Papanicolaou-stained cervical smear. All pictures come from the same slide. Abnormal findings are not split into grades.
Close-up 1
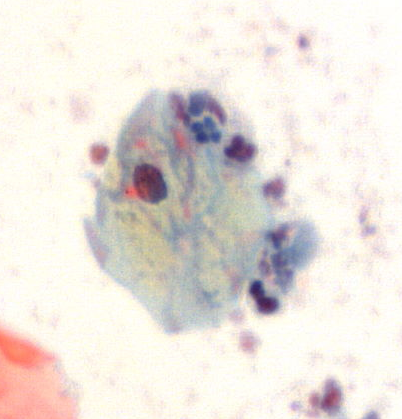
Read as normal cells (NILM).
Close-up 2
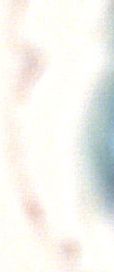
Not interpretable.